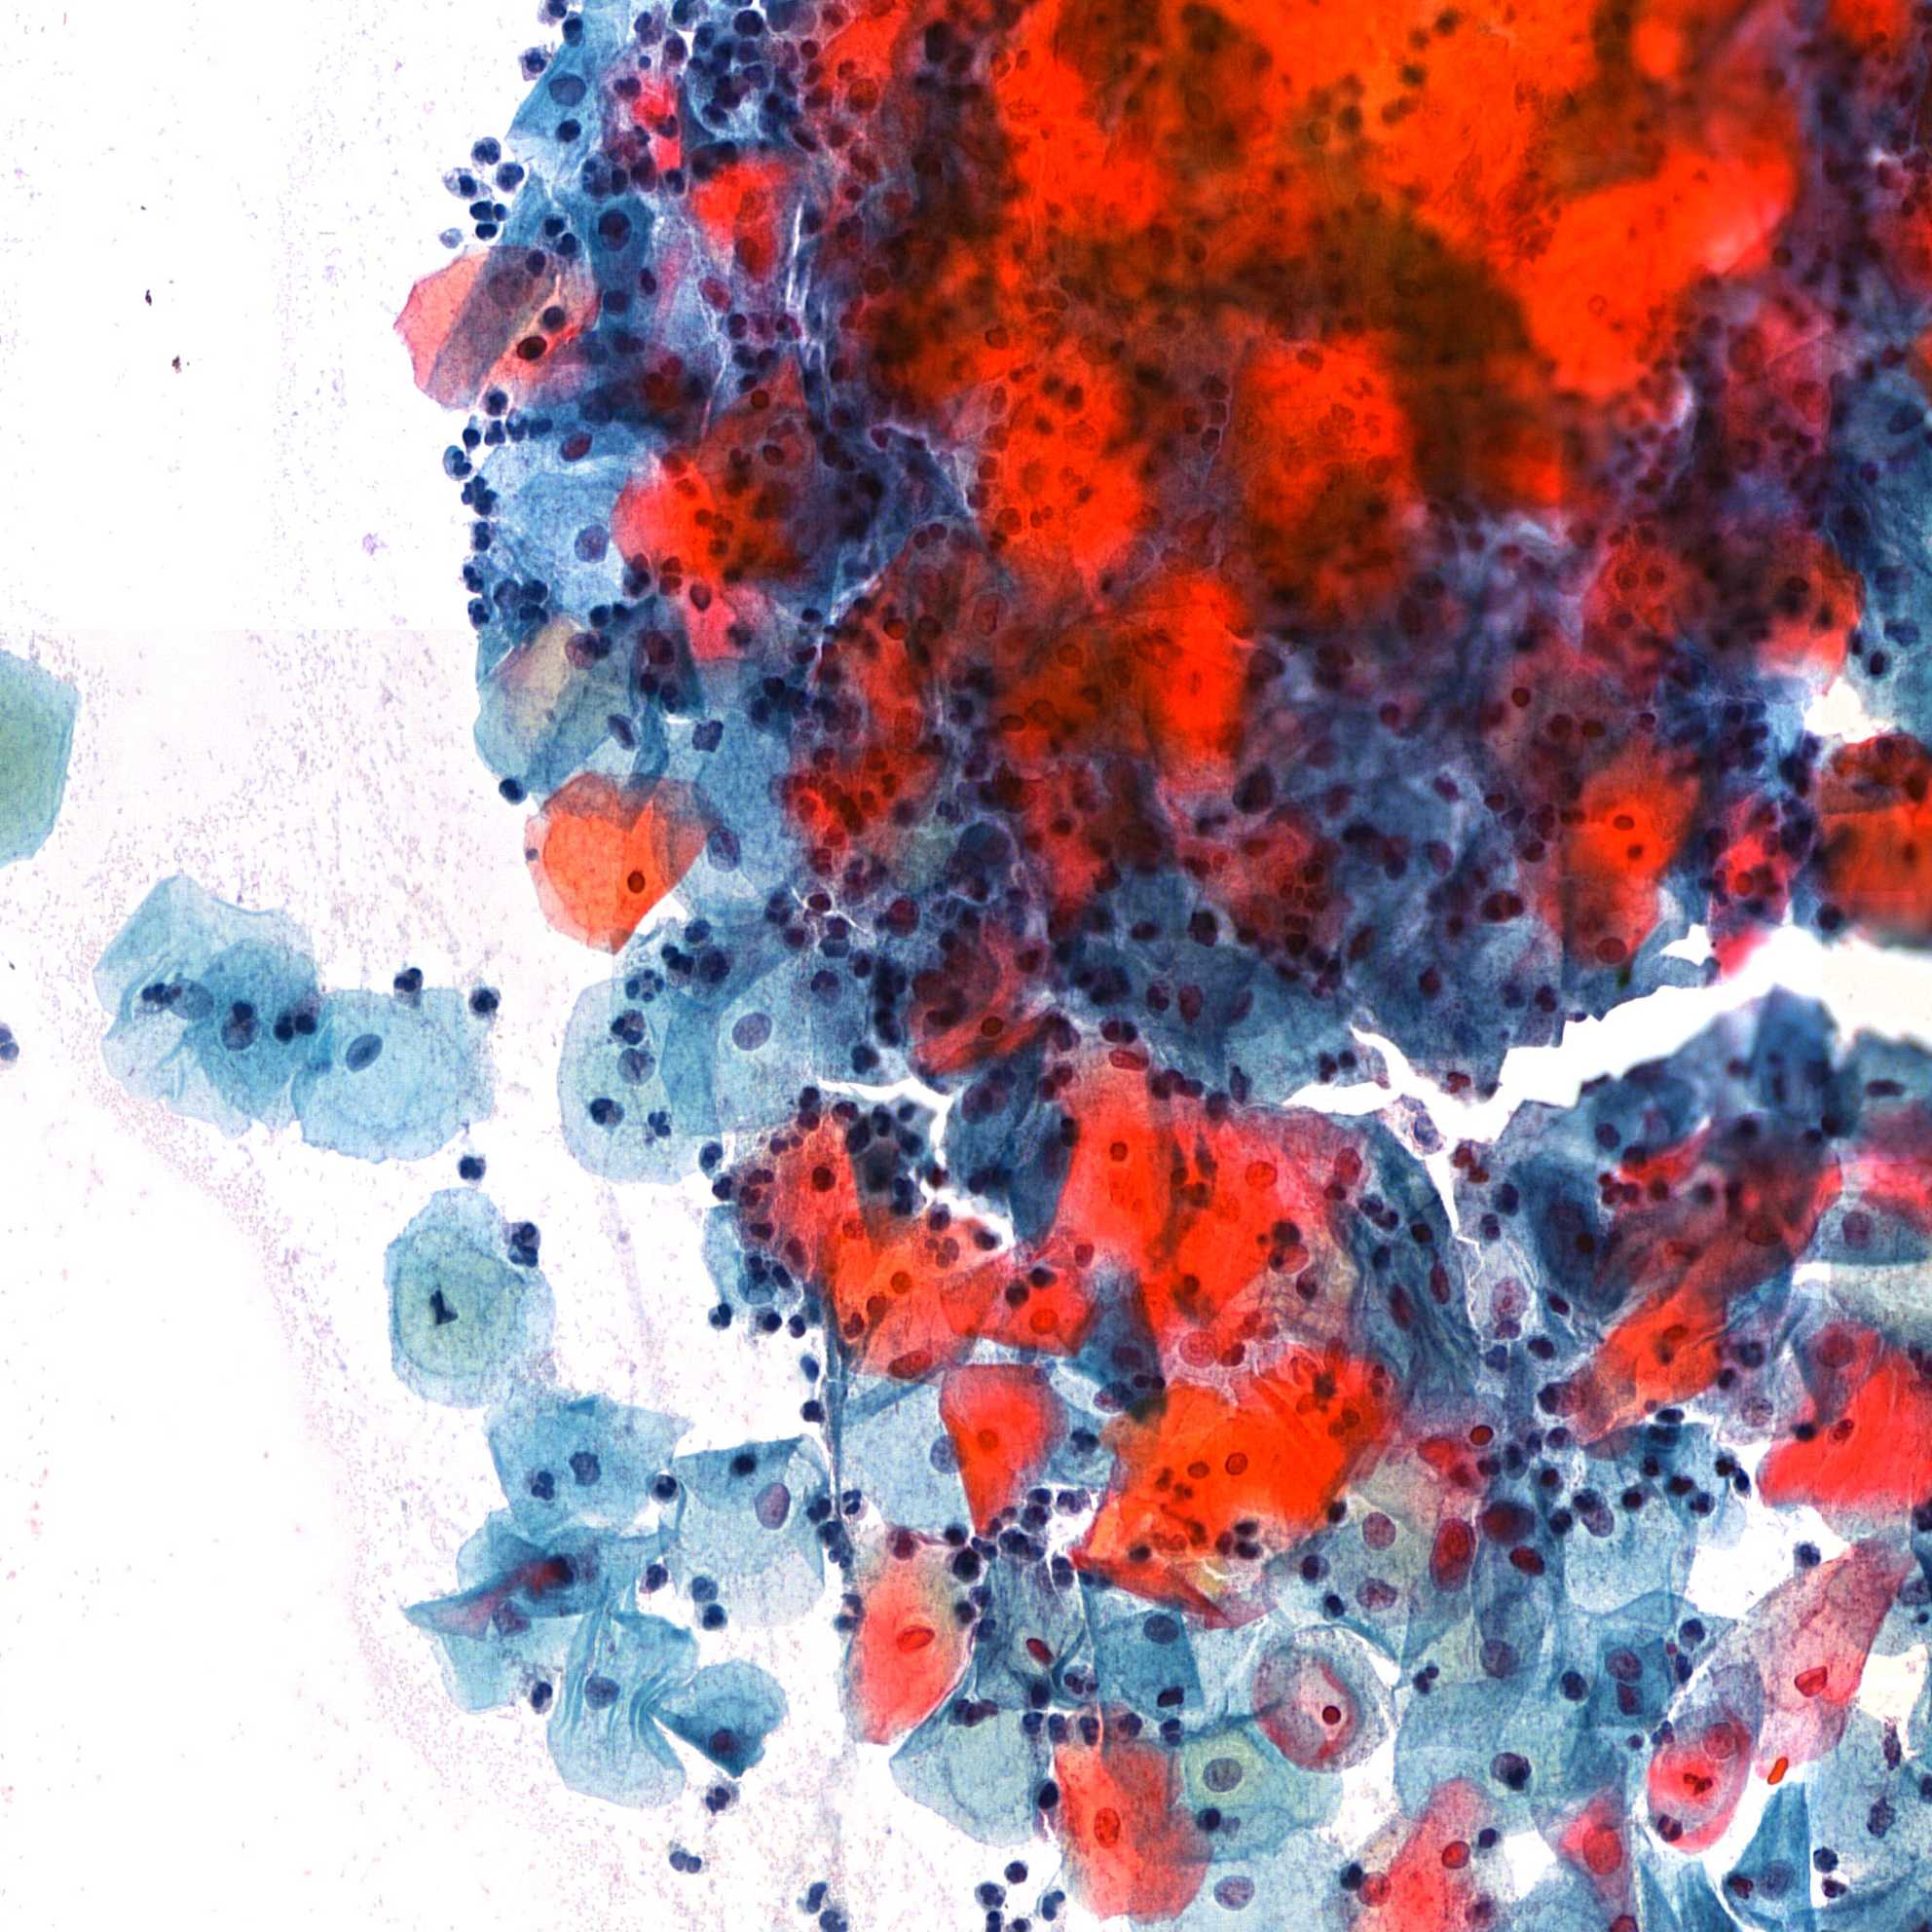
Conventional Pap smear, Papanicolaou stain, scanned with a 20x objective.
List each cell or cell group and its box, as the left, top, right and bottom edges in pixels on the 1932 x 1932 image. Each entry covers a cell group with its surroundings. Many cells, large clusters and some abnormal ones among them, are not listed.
Negative for intraepithelial lesion or malignancy (NILM) at left=303, top=142, right=688, bottom=495
Negative for intraepithelial lesion or malignancy (NILM) at left=1658, top=1259, right=1931, bottom=1614